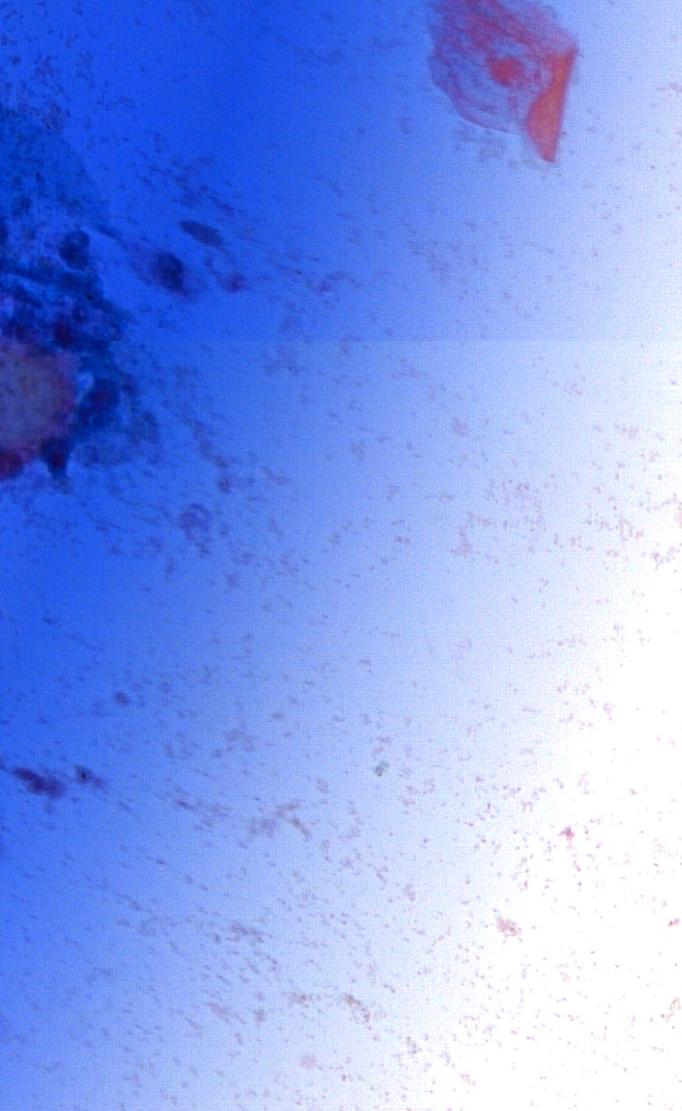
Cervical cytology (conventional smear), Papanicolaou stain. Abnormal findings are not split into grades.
Unsuitable for assessment.